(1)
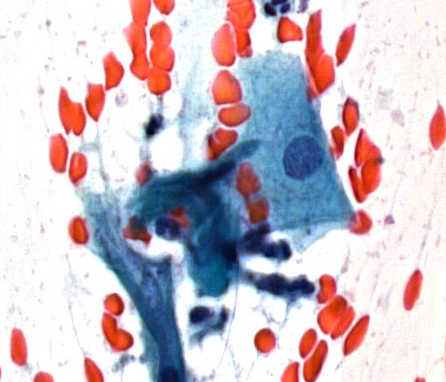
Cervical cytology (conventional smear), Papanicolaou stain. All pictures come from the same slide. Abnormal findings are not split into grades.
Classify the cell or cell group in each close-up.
Interpretation: normal cells (NILM).
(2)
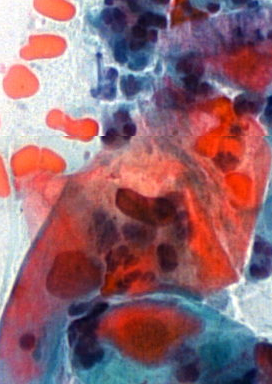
Interpretation: epithelial cell abnormality.
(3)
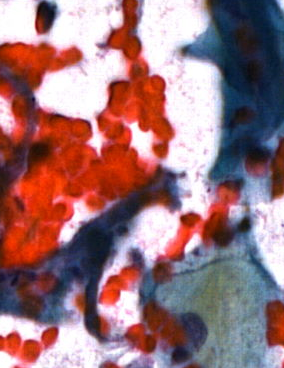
Seen here: normal cells (NILM).